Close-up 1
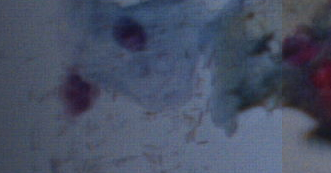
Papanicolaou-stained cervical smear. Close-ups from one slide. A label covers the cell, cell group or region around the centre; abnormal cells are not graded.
Interpretation: not interpretable.
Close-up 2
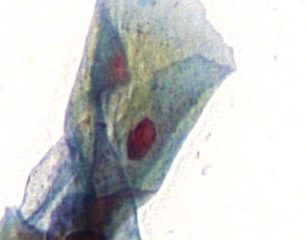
Classified as normal cells (NILM).
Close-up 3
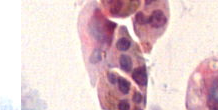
Classified as not interpretable.
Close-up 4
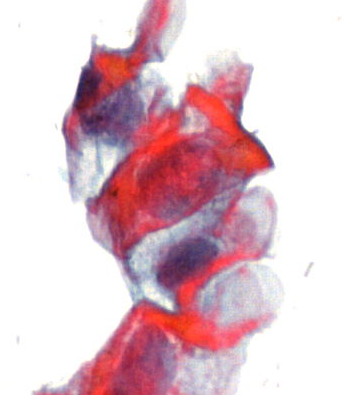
Interpretation: abnormal cells (epithelial cell abnormality).
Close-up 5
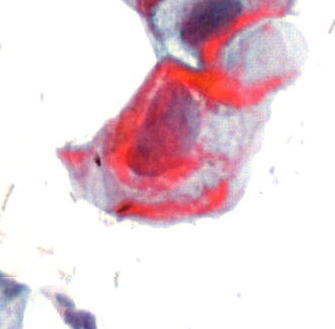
Read as abnormal cells (epithelial cell abnormality).